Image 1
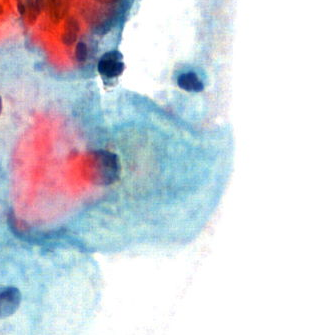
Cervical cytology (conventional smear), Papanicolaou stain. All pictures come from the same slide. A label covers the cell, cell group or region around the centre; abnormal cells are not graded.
Seen here: no epithelial abnormality (NILM).
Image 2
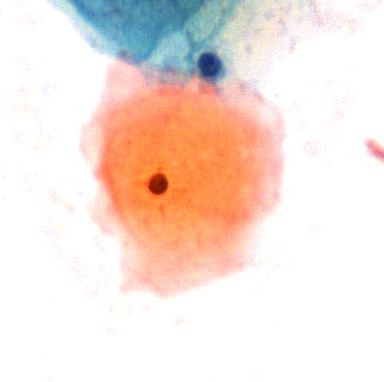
Classified as no epithelial abnormality (NILM).
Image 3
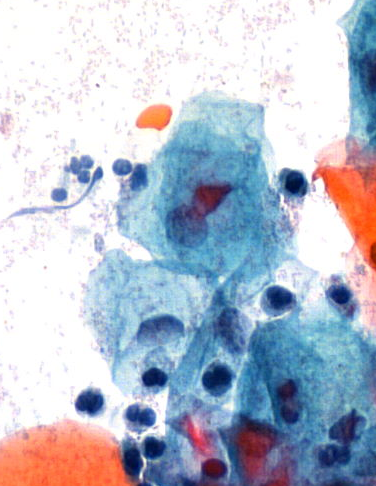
Classified as epithelial cell abnormality.
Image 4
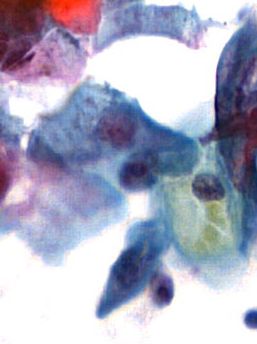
Seen here: no epithelial abnormality (NILM).
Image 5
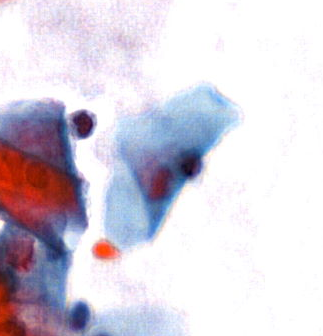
Interpretation: no epithelial abnormality (NILM).
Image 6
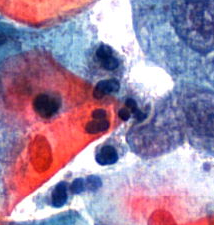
No epithelial abnormality (NILM).